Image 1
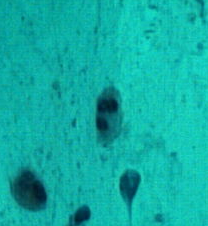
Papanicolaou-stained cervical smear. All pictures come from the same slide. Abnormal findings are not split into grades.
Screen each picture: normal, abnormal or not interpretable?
Seen here: unsuitable for assessment.
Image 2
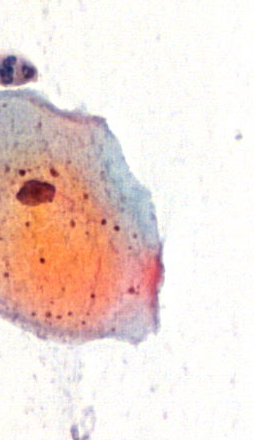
Classified as unsuitable for assessment.